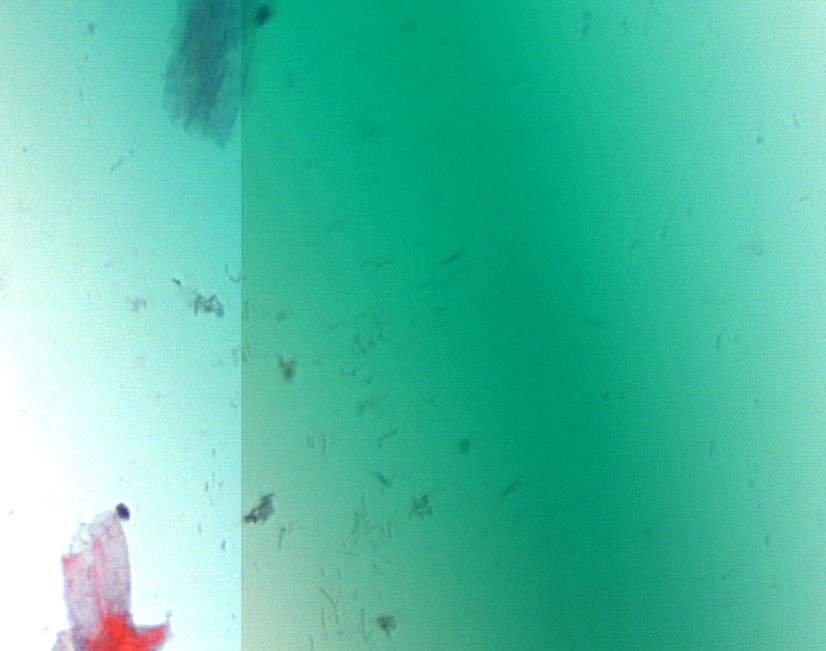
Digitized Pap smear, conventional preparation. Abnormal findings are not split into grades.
Screening result: not interpretable